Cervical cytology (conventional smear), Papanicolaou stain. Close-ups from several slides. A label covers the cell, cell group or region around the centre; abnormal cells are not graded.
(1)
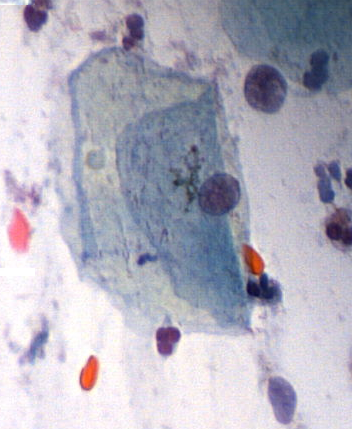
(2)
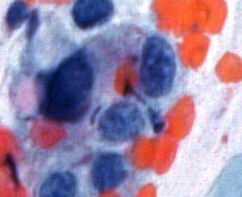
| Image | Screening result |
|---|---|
| 1 | negative for intraepithelial lesion or malignancy (NILM) |
| 2 | epithelial cell abnormality |